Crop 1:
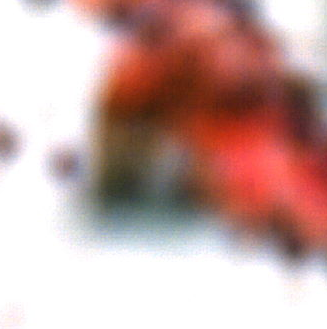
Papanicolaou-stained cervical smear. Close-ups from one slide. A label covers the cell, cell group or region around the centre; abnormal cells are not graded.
Classified as unsuitable for assessment.
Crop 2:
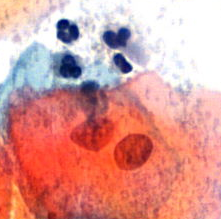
Read as epithelial cell abnormality.
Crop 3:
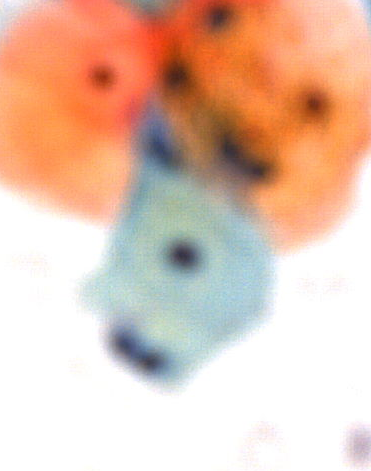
Read as unsuitable for assessment.
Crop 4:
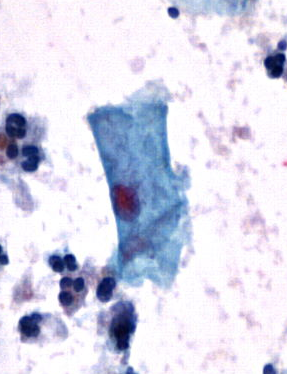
Interpretation: no epithelial abnormality (NILM).
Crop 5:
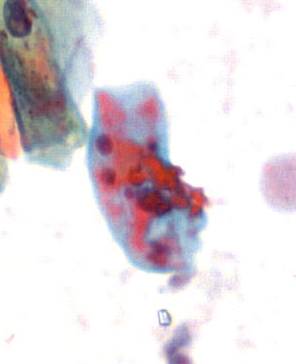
Read as unsuitable for assessment.